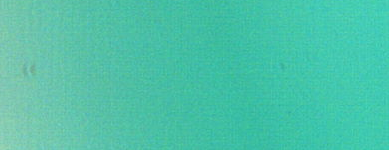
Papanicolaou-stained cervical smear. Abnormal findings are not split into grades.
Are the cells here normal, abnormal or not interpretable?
Interpretation: unsuitable for assessment.